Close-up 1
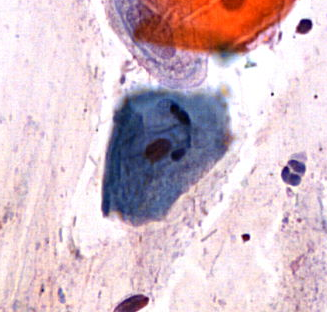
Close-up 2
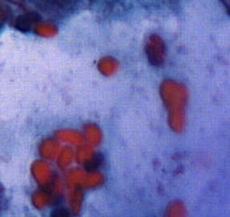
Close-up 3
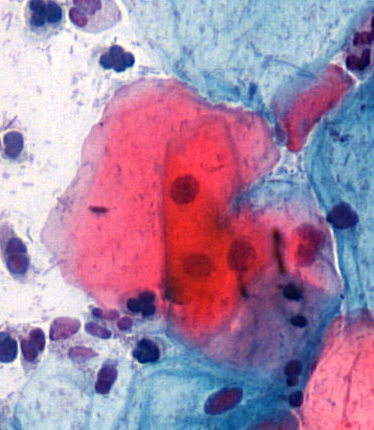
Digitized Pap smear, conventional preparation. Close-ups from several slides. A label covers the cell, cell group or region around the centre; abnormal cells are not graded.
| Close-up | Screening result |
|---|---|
| 1 | normal, NILM |
| 2 | not interpretable |
| 3 | normal, NILM |